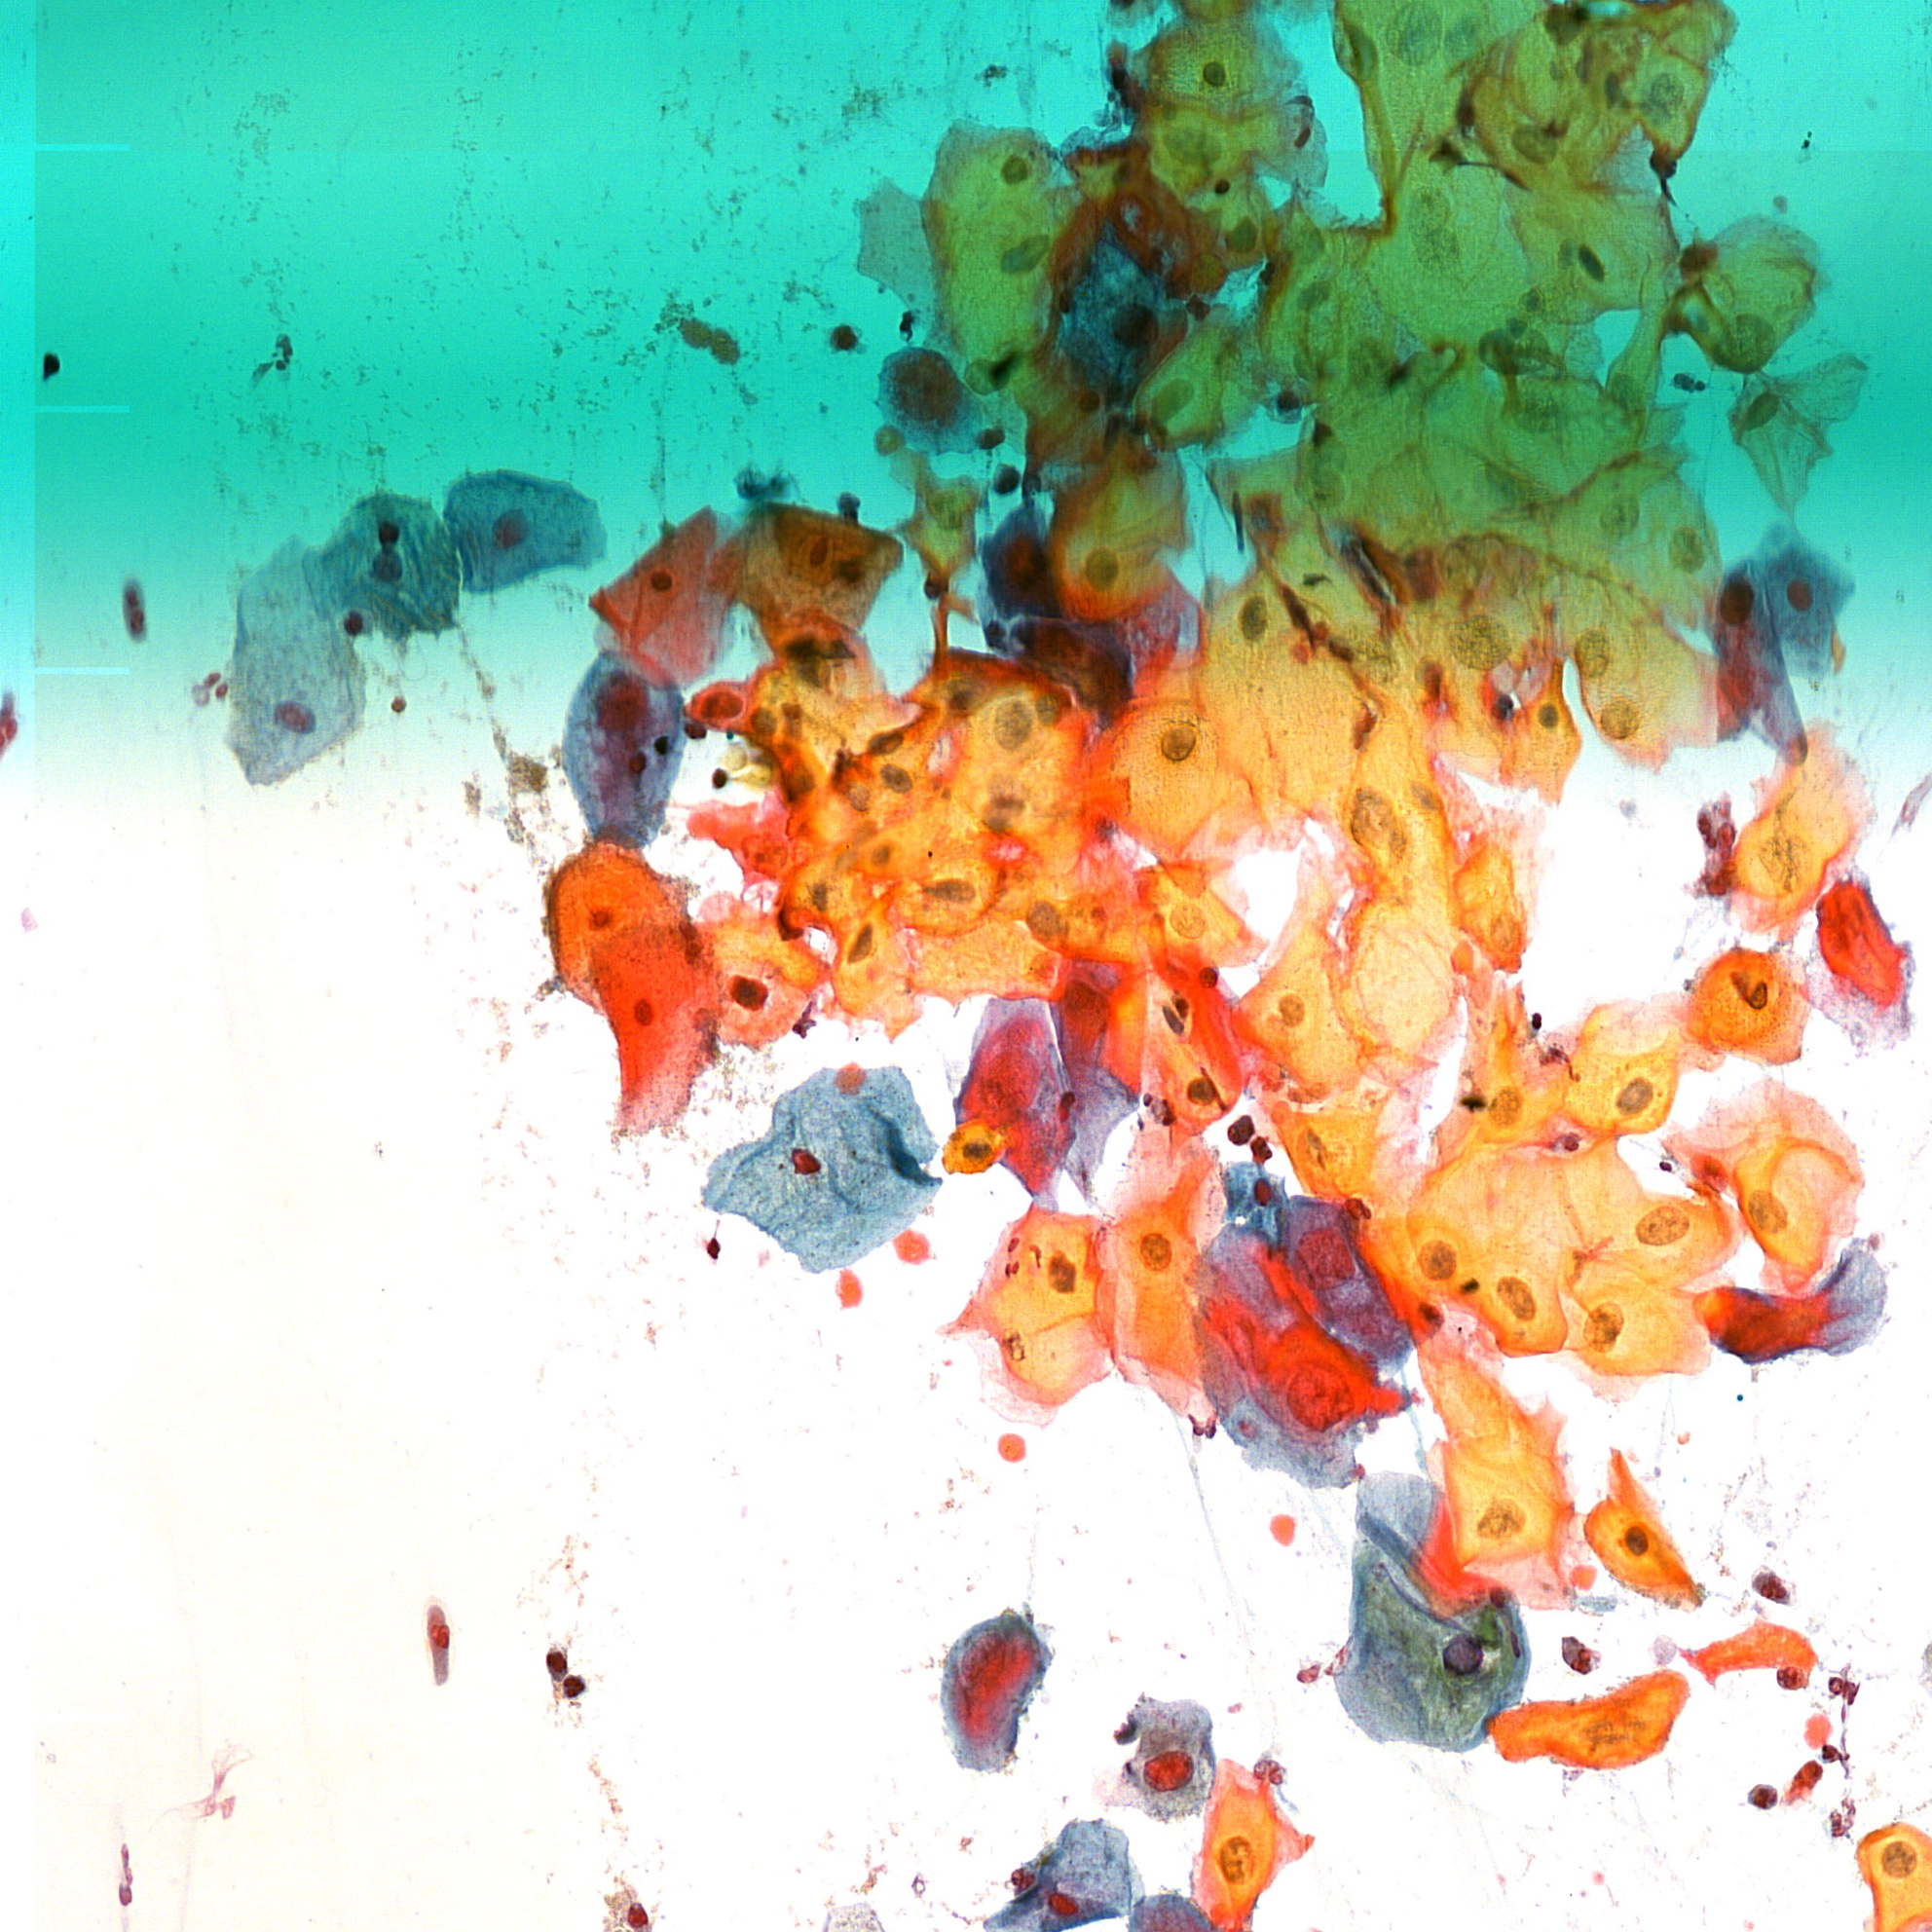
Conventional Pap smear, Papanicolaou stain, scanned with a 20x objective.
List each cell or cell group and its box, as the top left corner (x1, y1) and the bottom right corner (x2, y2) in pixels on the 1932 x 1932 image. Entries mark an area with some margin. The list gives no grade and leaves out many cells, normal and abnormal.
- x1=956, y1=142, x2=1263, y2=464: epithelial cell abnormality
- x1=825, y1=564, x2=1095, y2=785: epithelial cell abnormality
- x1=874, y1=621, x2=1091, y2=845: epithelial cell abnormality
- x1=483, y1=579, x2=773, y2=903: epithelial cell abnormality
- x1=857, y1=975, x2=1213, y2=1266: epithelial cell abnormality
- x1=612, y1=985, x2=1026, y2=1358: normal cells (NILM)
- x1=1495, y1=1241, x2=1746, y2=1458: epithelial cell abnormality
- x1=858, y1=1533, x2=1133, y2=1865: epithelial cell abnormality
- x1=1101, y1=1671, x2=1392, y2=1932: epithelial cell abnormality
- x1=1769, y1=1731, x2=1932, y2=1932: epithelial cell abnormality